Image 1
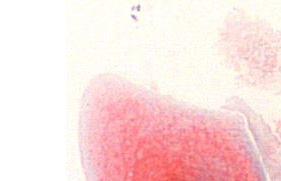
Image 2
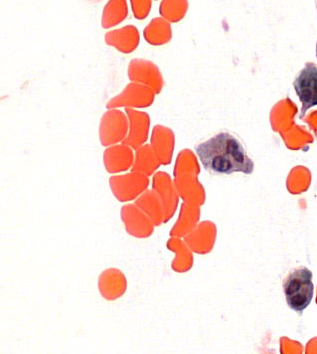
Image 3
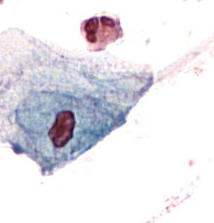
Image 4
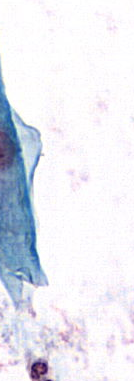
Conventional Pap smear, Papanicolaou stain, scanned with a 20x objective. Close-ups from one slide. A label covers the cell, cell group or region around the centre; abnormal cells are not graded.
Image 1: not suitable for evaluation
Image 2: not suitable for evaluation
Image 3: no epithelial abnormality (NILM)
Image 4: not suitable for evaluation